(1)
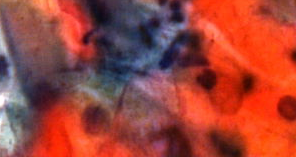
Papanicolaou-stained cervical smear.
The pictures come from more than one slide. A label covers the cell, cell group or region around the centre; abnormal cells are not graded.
Seen here: not interpretable.
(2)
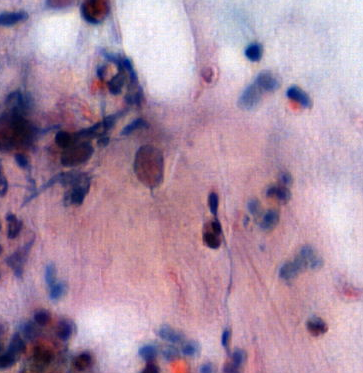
Seen here: not interpretable.
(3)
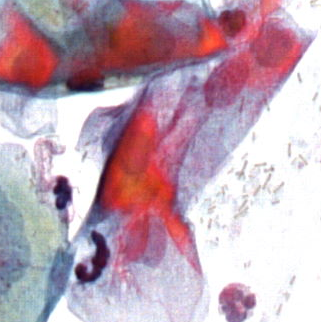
Classified as abnormal cells (epithelial cell abnormality).
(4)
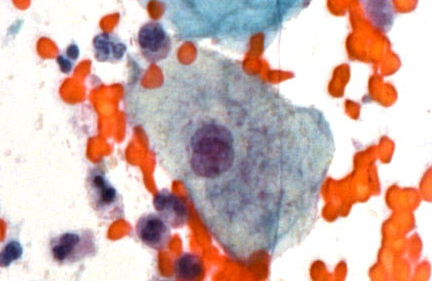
Seen here: normal cells (NILM).